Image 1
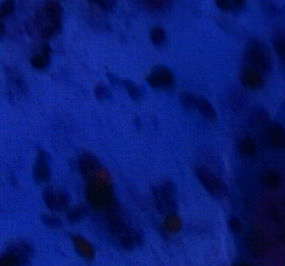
Cervical cytology (conventional smear), Papanicolaou stain.
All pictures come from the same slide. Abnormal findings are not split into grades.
Screening result: not suitable for evaluation
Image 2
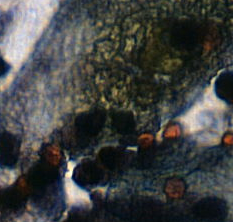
Screening result: not suitable for evaluation
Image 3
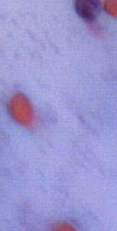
Screening result: not suitable for evaluation